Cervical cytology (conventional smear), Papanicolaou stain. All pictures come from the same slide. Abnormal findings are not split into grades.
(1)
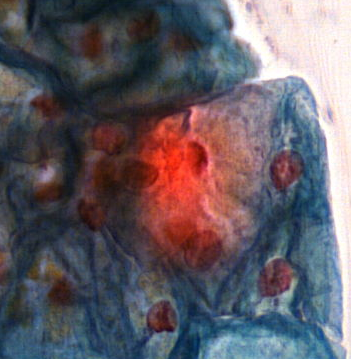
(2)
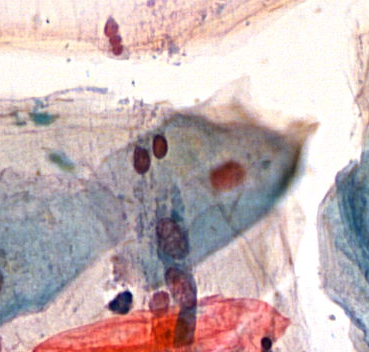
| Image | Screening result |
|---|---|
| 1 | no epithelial abnormality (NILM) |
| 2 | no epithelial abnormality (NILM) |